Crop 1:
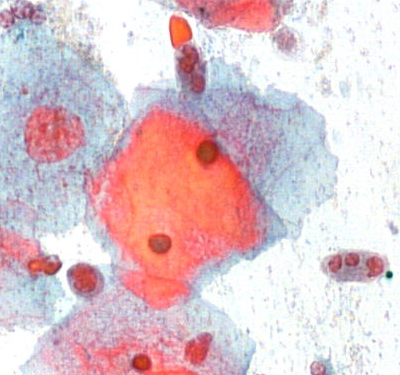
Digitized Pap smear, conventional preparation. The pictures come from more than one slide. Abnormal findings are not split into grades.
Classified as normal cells (NILM).
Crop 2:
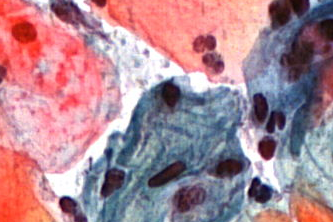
Interpretation: normal cells (NILM).
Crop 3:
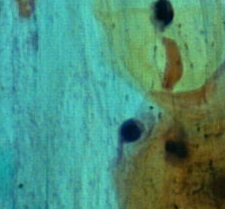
Classified as not interpretable.